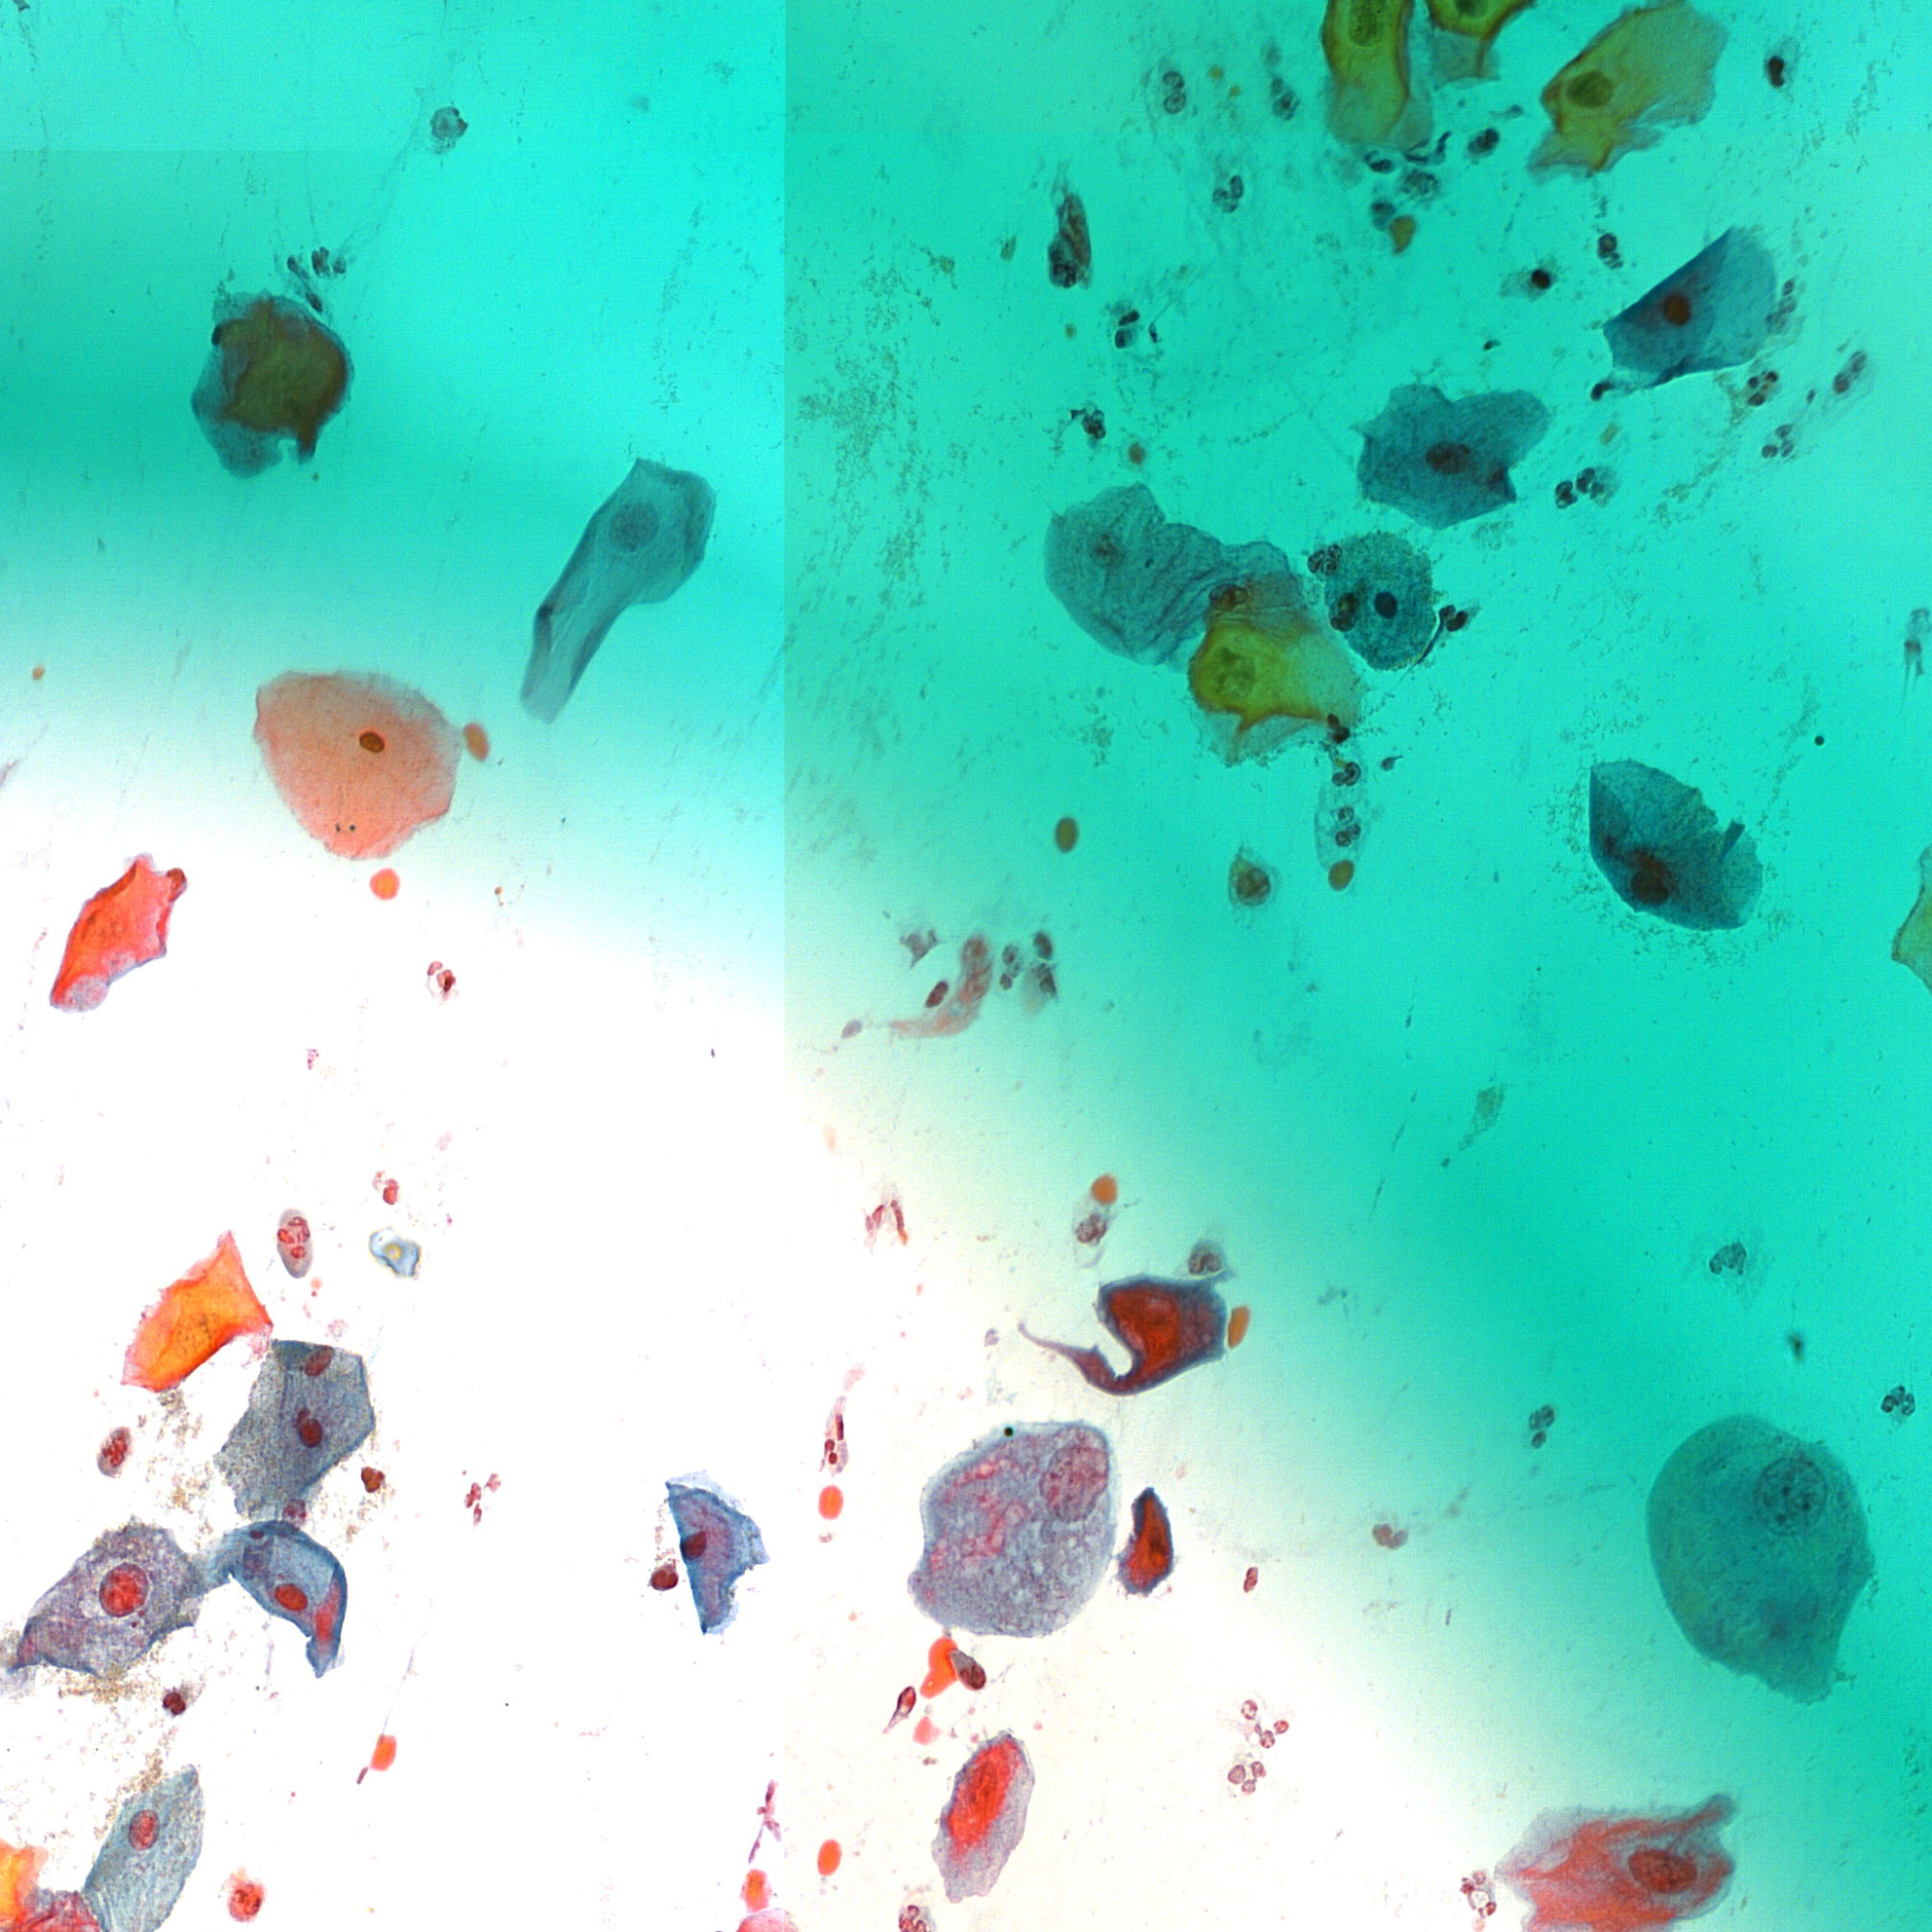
Conventional Pap smear, Papanicolaou stain, scanned with a 20x objective.
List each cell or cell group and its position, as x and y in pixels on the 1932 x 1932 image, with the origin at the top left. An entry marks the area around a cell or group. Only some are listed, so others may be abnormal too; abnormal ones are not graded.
1. Normal cells (NILM): x=1514, y=282
2. Normal cells (NILM): x=1338, y=495
3. Normal cells (NILM): x=362, y=793
4. Normal cells (NILM): x=197, y=1319
5. Normal cells (NILM): x=300, y=1416
6. Abnormal epithelial cells: x=1014, y=1525
7. Normal cells (NILM): x=716, y=1557
8. Abnormal epithelial cells: x=1600, y=1888
9. Normal cells (NILM): x=35, y=1895